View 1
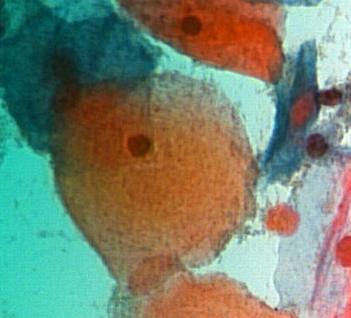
Papanicolaou-stained cervical smear.
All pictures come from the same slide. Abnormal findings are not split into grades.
Seen here: normal cells (NILM).
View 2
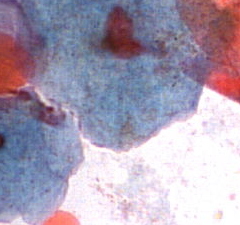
Normal cells (NILM).
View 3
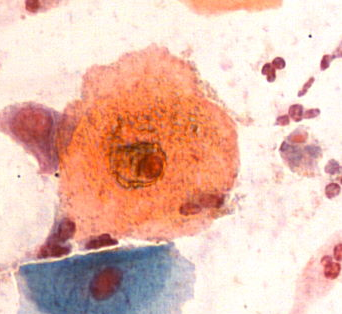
Read as normal cells (NILM).
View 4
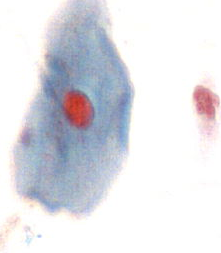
Read as normal cells (NILM).
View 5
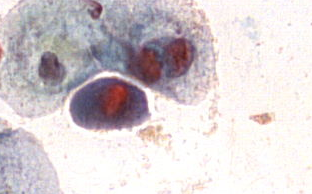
Read as normal cells (NILM).
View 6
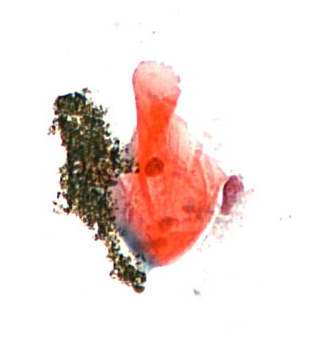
Classified as normal cells (NILM).
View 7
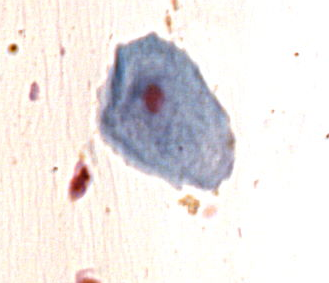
Normal cells (NILM).
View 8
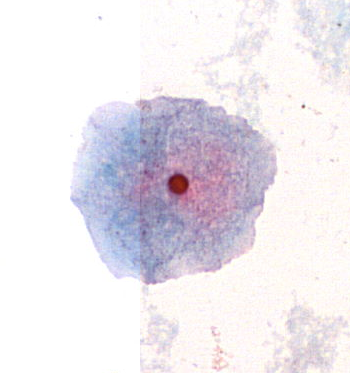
Interpretation: normal cells (NILM).